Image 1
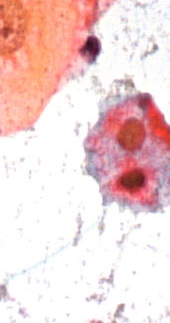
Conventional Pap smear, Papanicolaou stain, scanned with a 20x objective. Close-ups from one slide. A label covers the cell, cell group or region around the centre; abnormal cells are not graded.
Screening result: not interpretable
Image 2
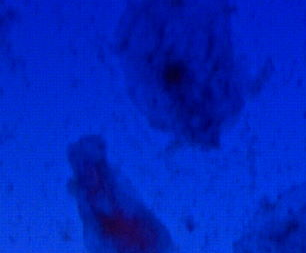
Screening result: not interpretable
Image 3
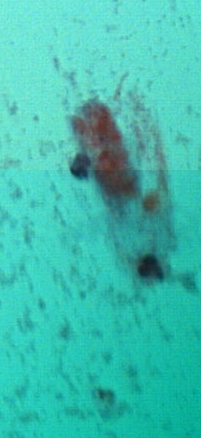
Screening result: not interpretable
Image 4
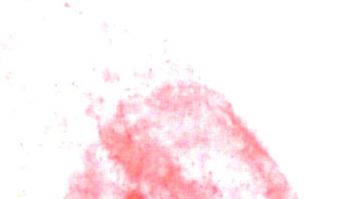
Screening result: not interpretable
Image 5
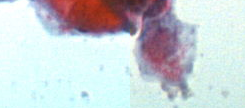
Screening result: not interpretable
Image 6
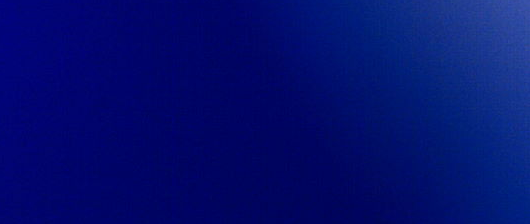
Screening result: not interpretable